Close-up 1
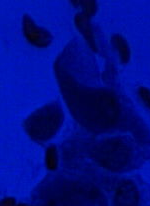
Conventional Pap smear, Papanicolaou stain, scanned with a 20x objective.
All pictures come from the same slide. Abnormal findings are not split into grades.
Screening result: not interpretable
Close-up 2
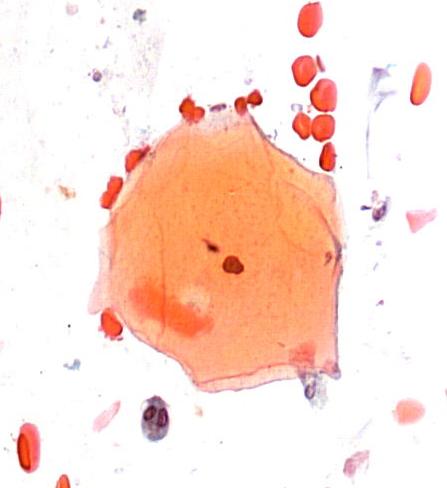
Screening result: no epithelial abnormality (NILM)
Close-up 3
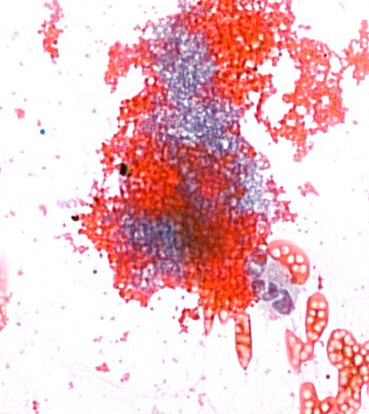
Screening result: not interpretable
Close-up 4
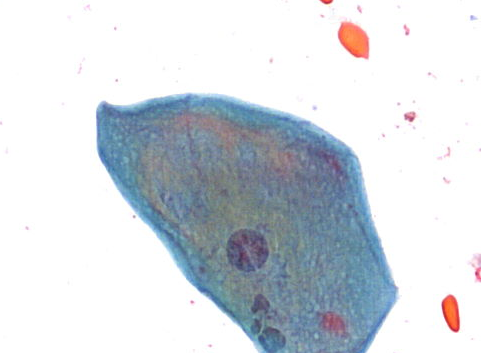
Screening result: no epithelial abnormality (NILM)
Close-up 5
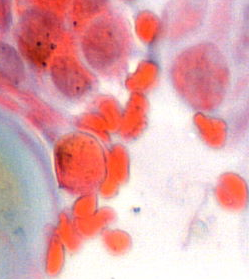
Screening result: not interpretable